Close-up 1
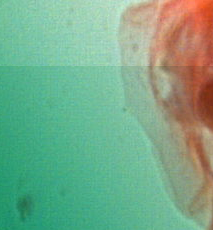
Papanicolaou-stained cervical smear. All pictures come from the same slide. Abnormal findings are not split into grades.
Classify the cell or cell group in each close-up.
Interpretation: unsuitable for assessment.
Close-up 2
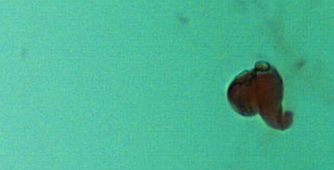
Classified as unsuitable for assessment.
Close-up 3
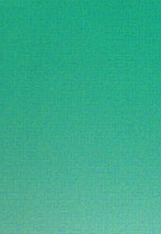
Unsuitable for assessment.